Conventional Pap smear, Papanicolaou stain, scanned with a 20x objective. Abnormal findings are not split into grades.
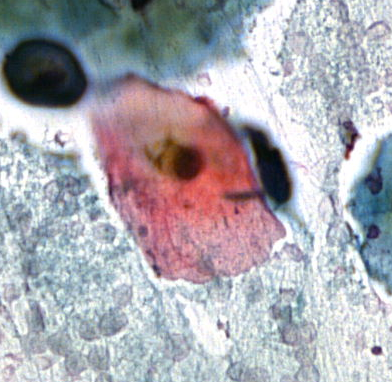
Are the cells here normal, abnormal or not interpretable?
Not interpretable.